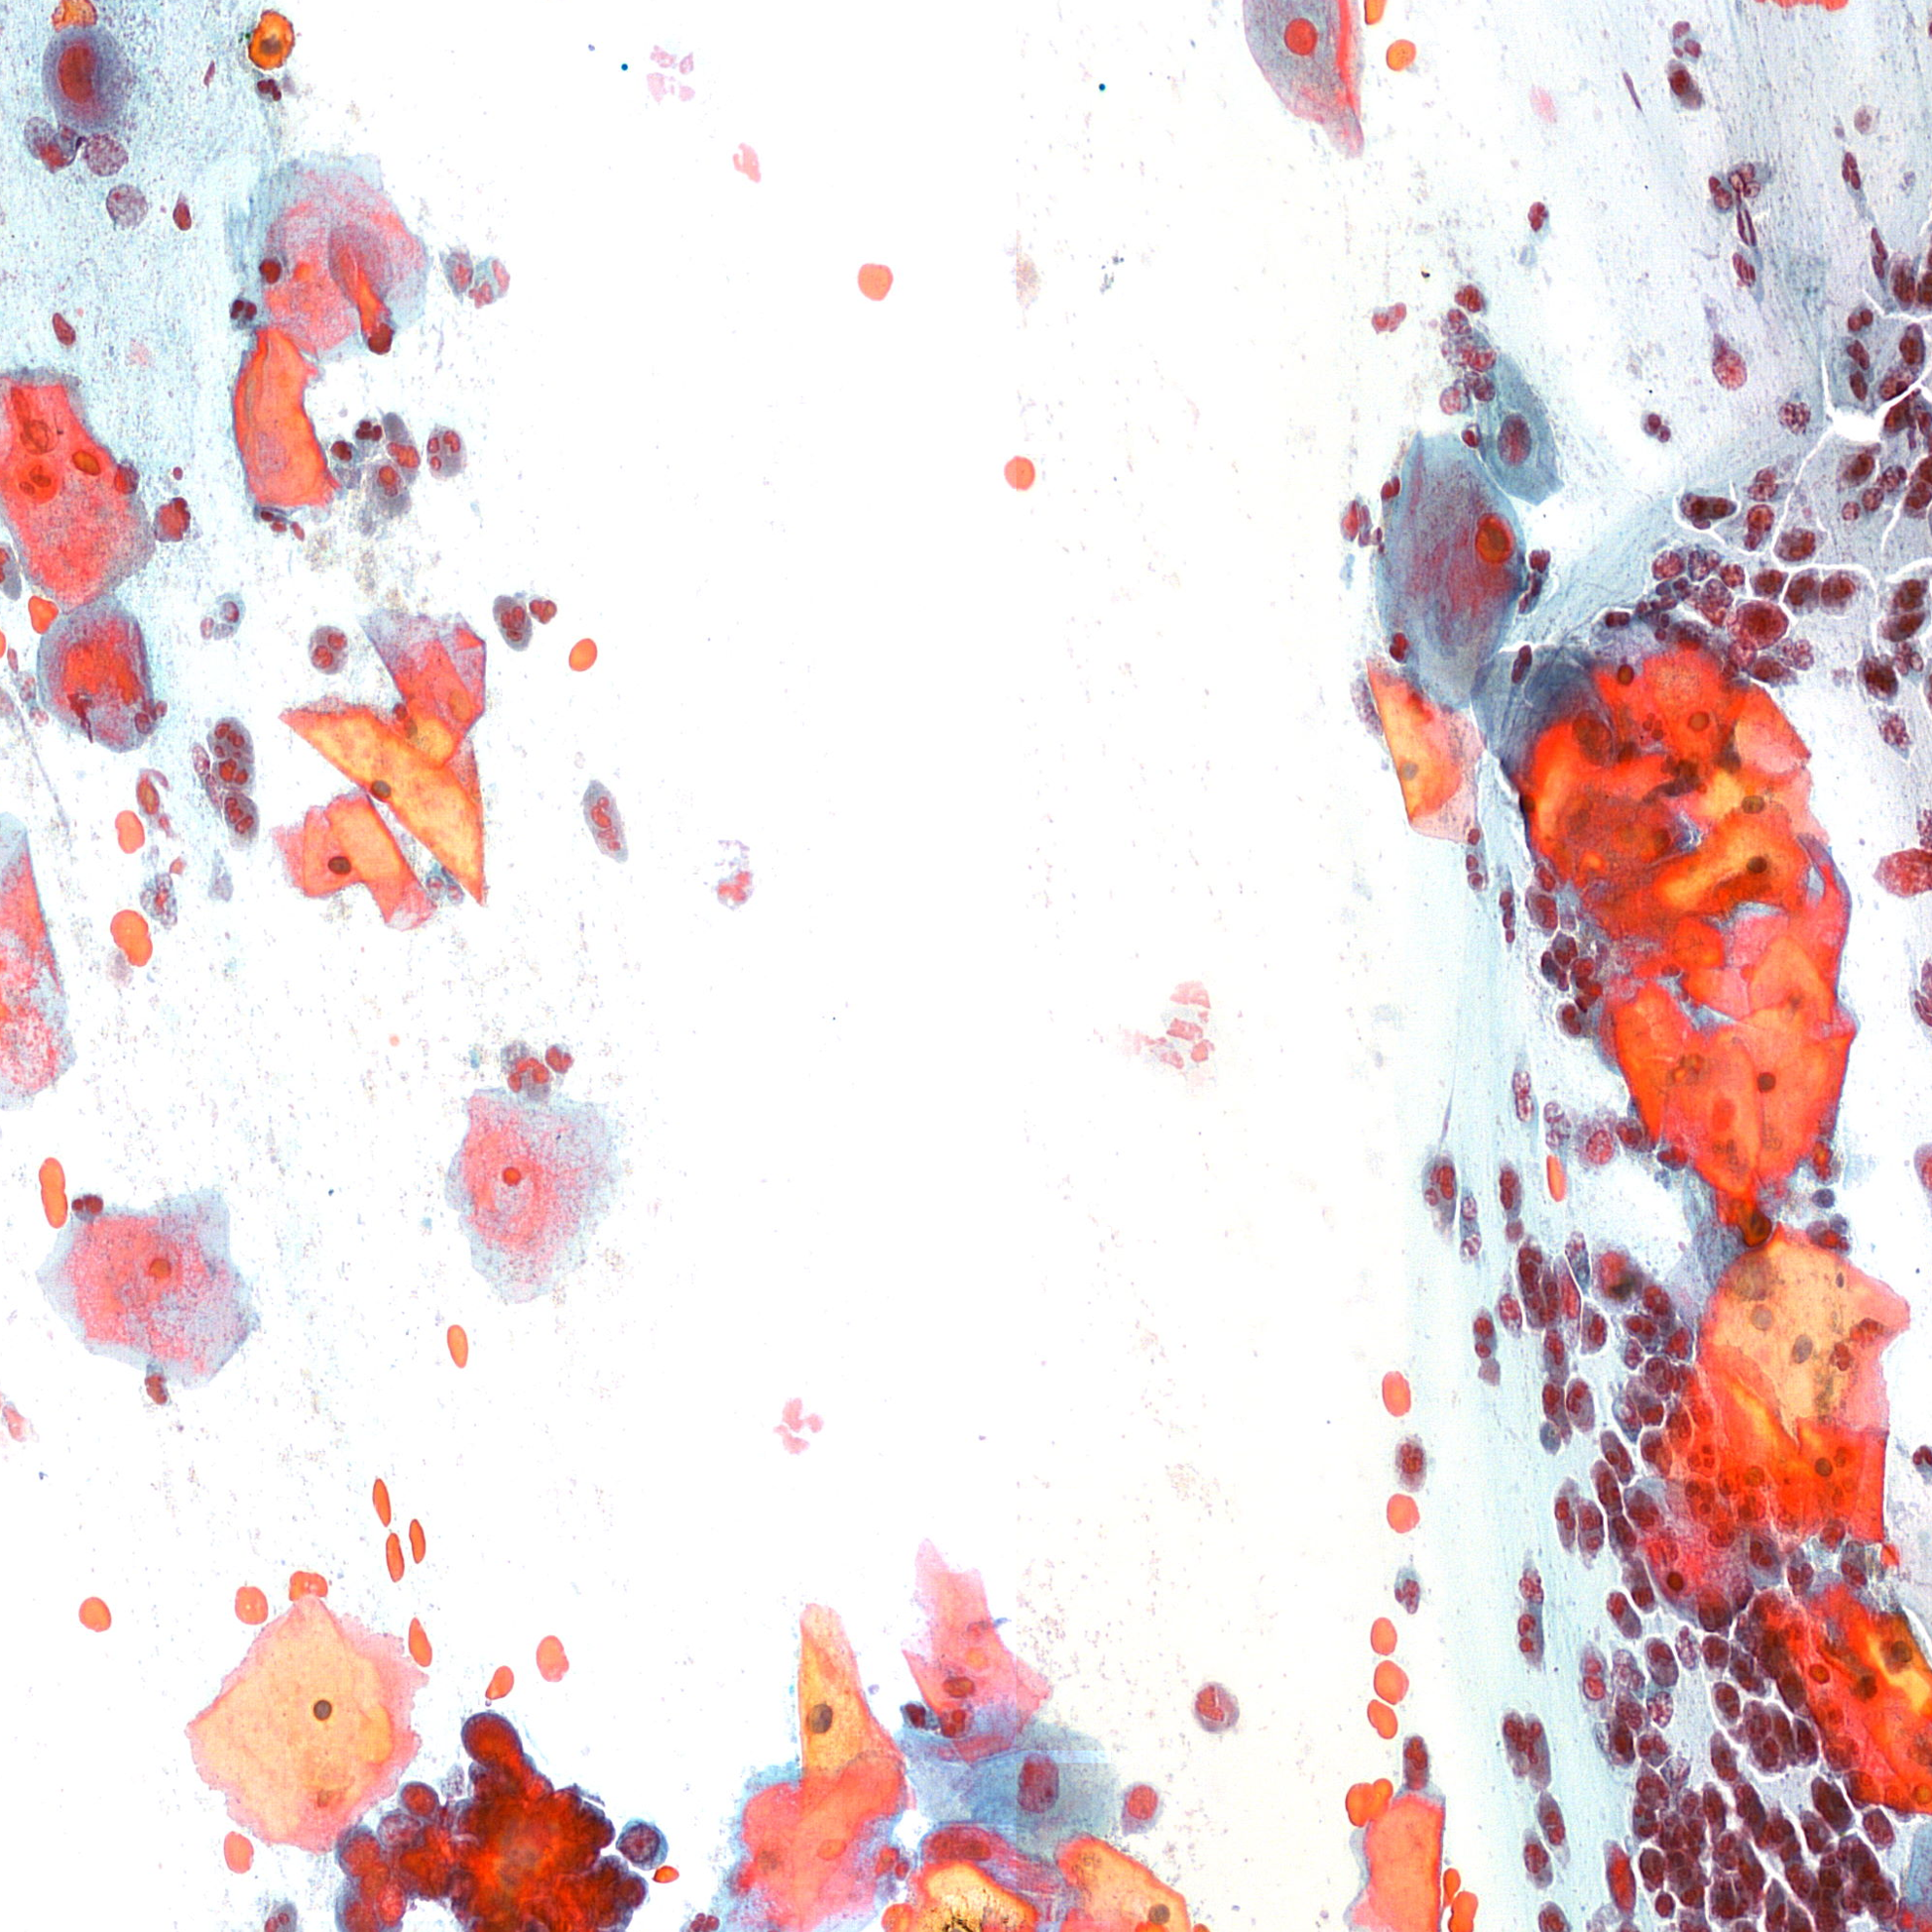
Cervical cytology (conventional smear), Papanicolaou stain.
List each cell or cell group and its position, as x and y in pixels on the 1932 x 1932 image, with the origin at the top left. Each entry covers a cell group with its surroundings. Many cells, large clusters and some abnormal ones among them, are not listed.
Epithelial cell abnormality: x=1471, y=511
Negative for intraepithelial lesion or malignancy (NILM): x=69, y=489; x=1432, y=755; x=520, y=1190; x=312, y=1725; x=827, y=1769
Not suitable for evaluation: x=1324, y=66; x=5, y=897; x=512, y=1861